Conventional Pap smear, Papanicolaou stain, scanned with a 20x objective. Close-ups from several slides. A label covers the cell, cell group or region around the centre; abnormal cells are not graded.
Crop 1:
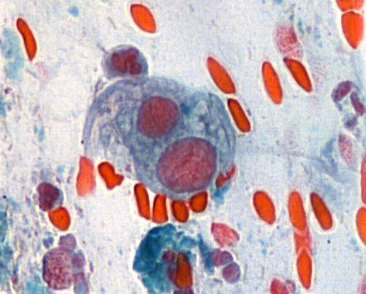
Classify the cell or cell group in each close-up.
Read as abnormal epithelial cells.
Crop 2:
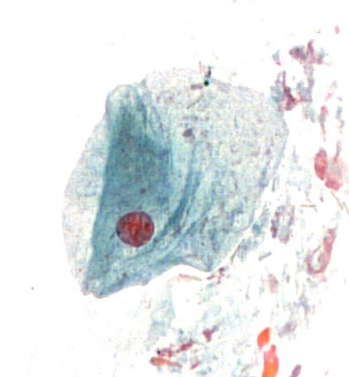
Read as normal cells (NILM).
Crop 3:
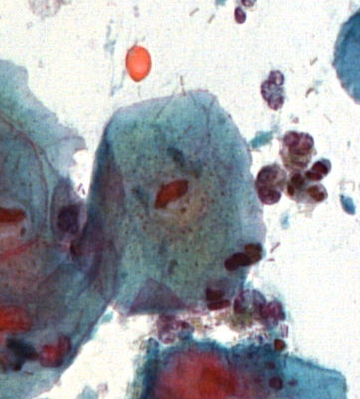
Seen here: normal cells (NILM).
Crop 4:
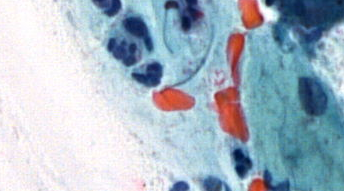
Classified as normal cells (NILM).
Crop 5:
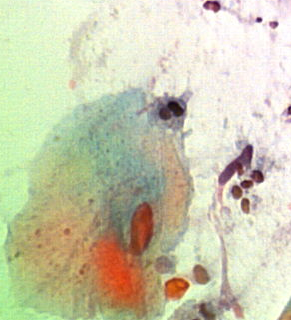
Interpretation: normal cells (NILM).
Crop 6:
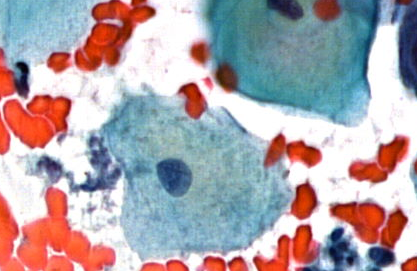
Classified as normal cells (NILM).
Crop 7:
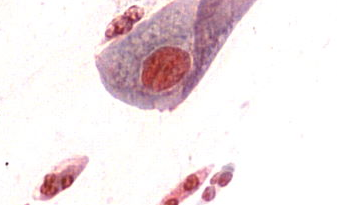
Classified as abnormal epithelial cells.
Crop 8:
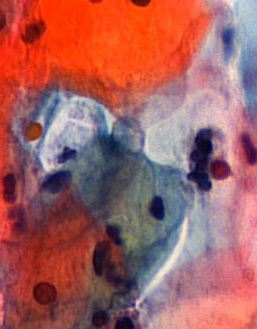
Interpretation: normal cells (NILM).